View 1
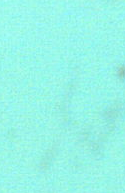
Papanicolaou-stained cervical smear.
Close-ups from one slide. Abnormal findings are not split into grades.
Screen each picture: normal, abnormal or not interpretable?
Read as unsuitable for assessment.
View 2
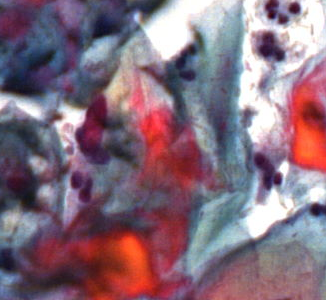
Seen here: unsuitable for assessment.
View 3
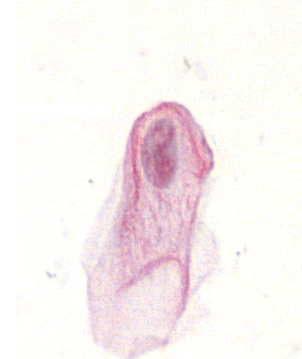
Classified as unsuitable for assessment.
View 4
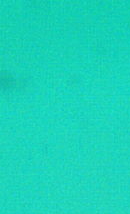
Read as unsuitable for assessment.